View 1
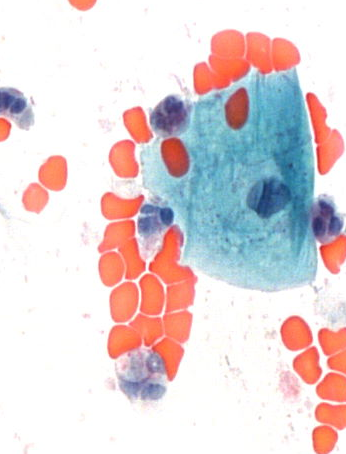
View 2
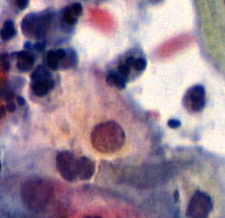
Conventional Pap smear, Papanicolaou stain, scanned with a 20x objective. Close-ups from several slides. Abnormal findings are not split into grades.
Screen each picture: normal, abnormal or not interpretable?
View 1: no epithelial abnormality (NILM)
View 2: no epithelial abnormality (NILM)